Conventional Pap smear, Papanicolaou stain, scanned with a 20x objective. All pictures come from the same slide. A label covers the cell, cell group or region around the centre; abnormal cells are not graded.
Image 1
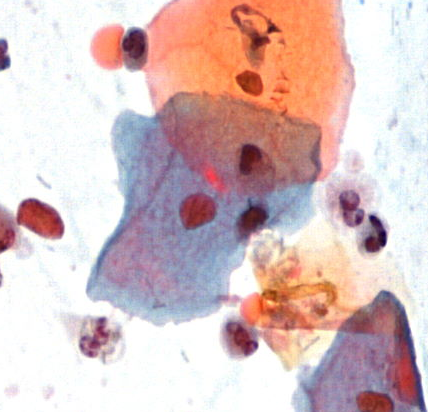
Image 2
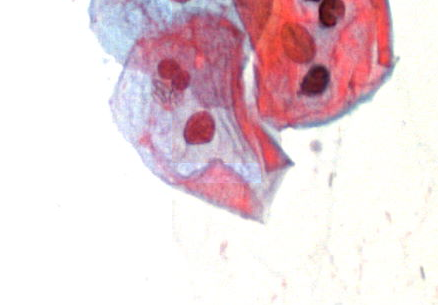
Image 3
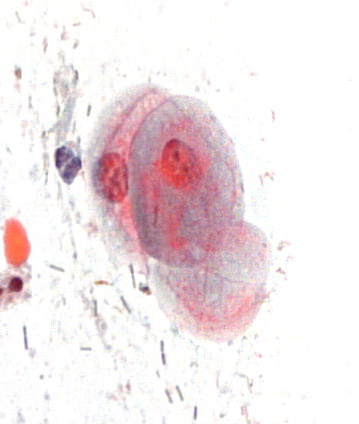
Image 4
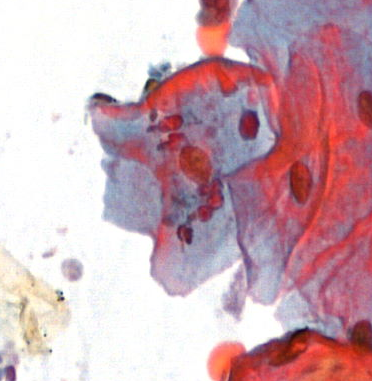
Image 1: normal, NILM
Image 2: normal, NILM
Image 3: normal, NILM
Image 4: normal, NILM